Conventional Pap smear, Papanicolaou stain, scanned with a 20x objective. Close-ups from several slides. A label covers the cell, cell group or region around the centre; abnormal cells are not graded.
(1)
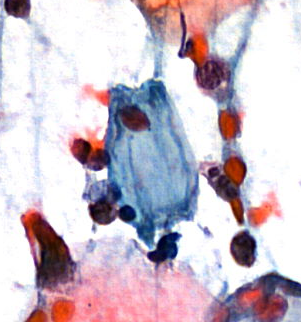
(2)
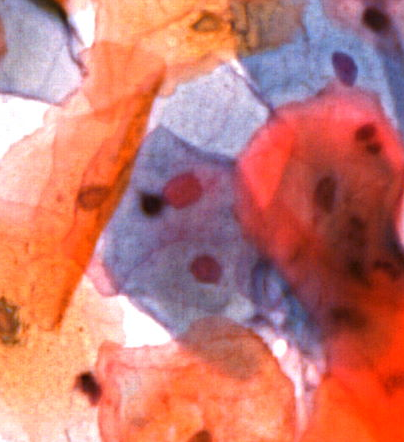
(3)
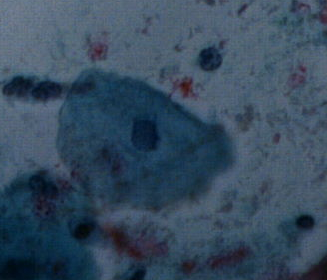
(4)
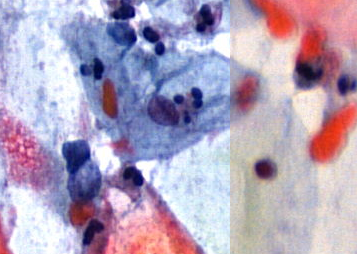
Image 1: no epithelial abnormality (NILM)
Image 2: no epithelial abnormality (NILM)
Image 3: no epithelial abnormality (NILM)
Image 4: no epithelial abnormality (NILM)